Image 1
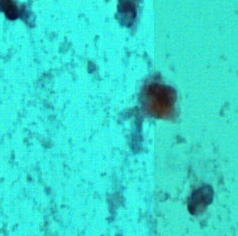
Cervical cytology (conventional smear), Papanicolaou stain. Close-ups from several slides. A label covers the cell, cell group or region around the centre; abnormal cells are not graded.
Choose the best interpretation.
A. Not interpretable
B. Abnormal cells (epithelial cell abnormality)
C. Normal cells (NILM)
A. Not interpretable
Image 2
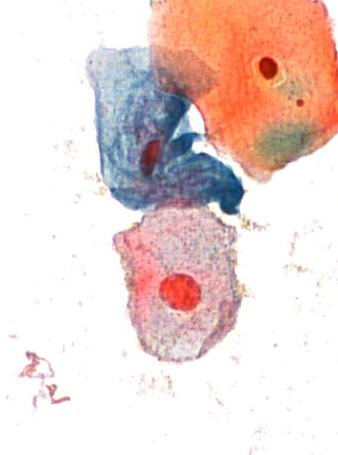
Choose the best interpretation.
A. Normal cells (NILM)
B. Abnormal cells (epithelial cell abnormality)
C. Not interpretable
B. Abnormal cells (epithelial cell abnormality)
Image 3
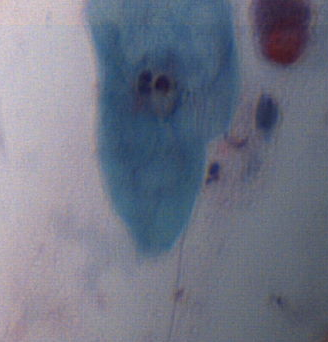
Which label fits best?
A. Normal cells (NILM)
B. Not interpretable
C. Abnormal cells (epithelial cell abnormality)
B. Not interpretable